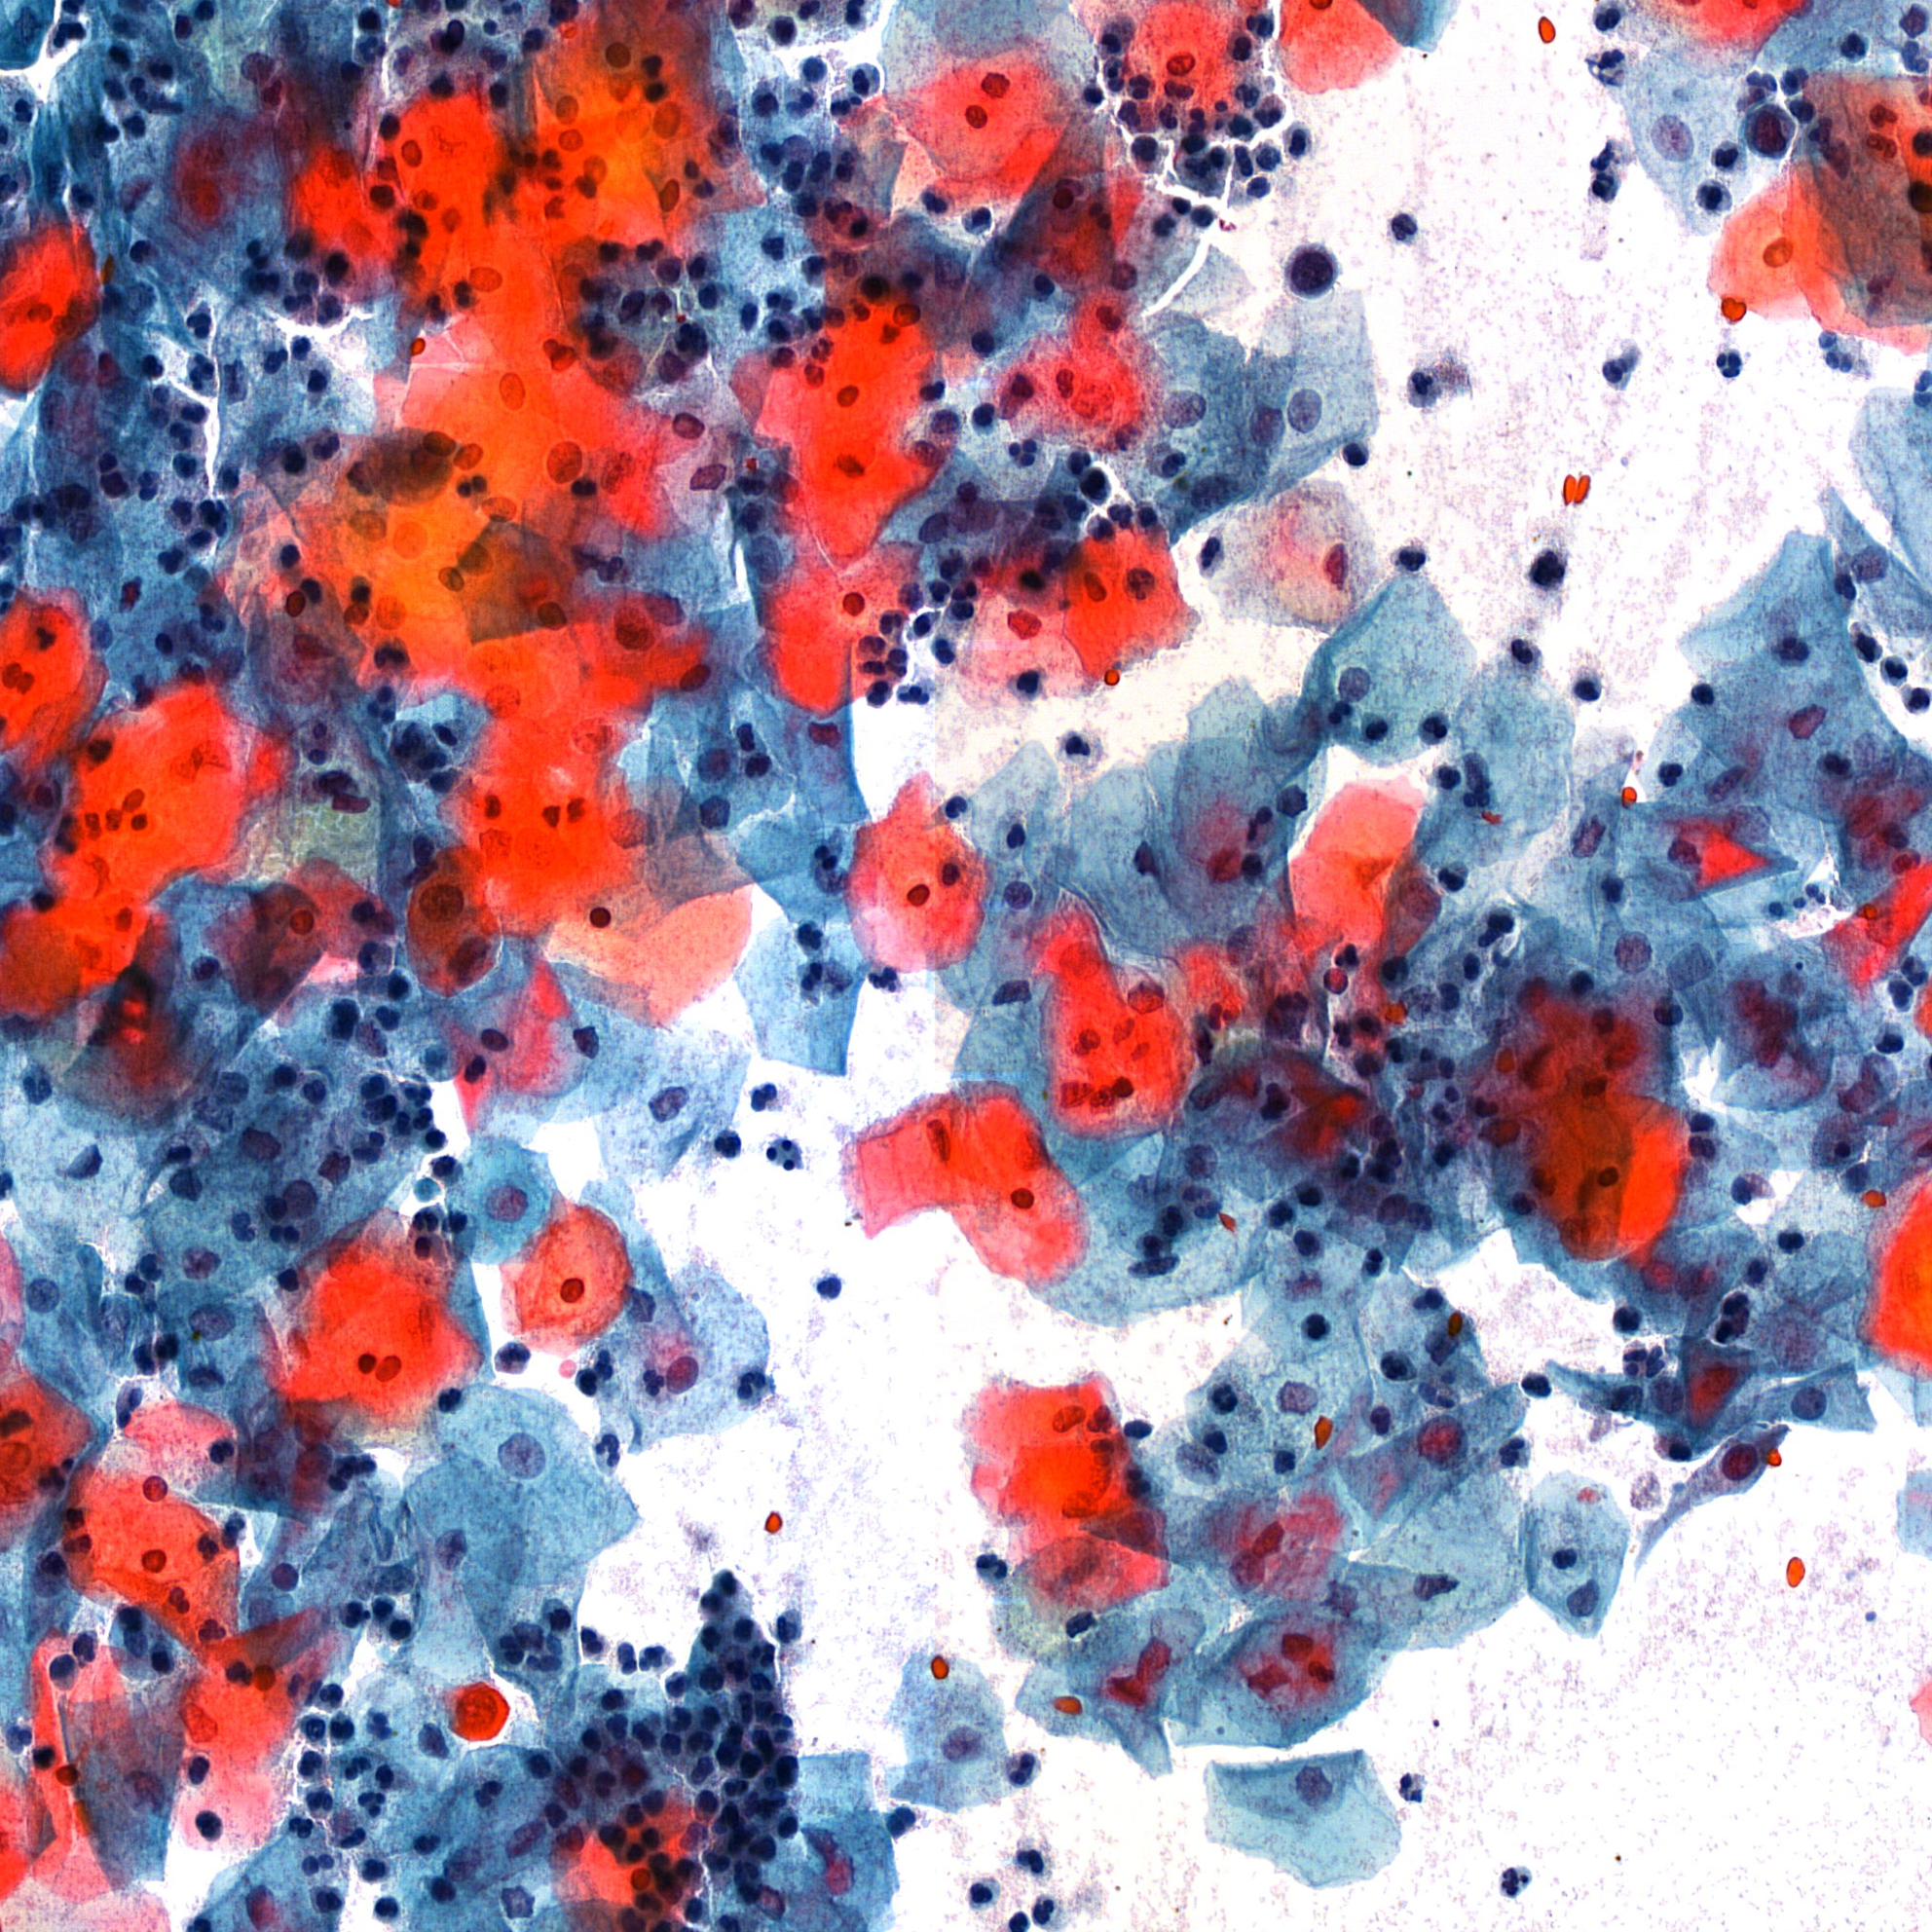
Papanicolaou-stained cervical smear.
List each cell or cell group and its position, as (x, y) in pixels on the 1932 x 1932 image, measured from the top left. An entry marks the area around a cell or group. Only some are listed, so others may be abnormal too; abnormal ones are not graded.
Abnormal epithelial cells: (1783, 214); (1781, 1026); (1705, 1421)
Normal cells (NILM): (952, 1736); (51, 1828); (1307, 1828)